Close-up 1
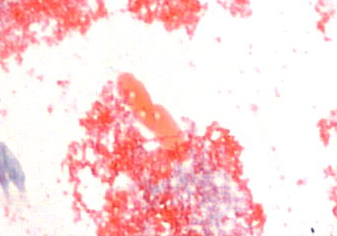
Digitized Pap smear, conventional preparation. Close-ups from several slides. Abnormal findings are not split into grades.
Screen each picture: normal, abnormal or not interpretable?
Classified as unsuitable for assessment.
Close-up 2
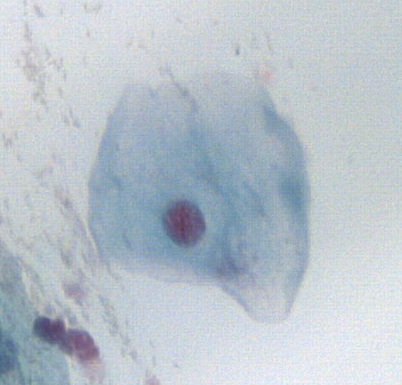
Seen here: normal cells (NILM).
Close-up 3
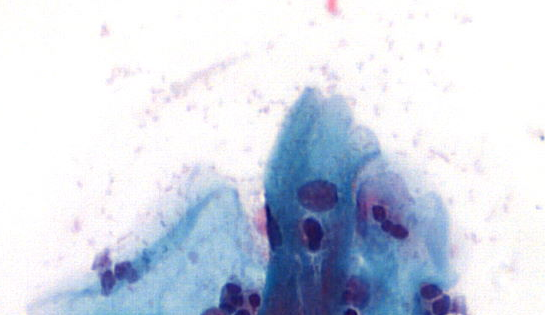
Normal cells (NILM).
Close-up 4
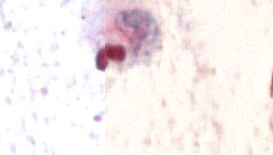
Interpretation: unsuitable for assessment.
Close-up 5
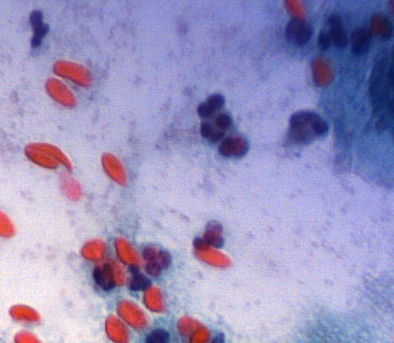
Classified as unsuitable for assessment.